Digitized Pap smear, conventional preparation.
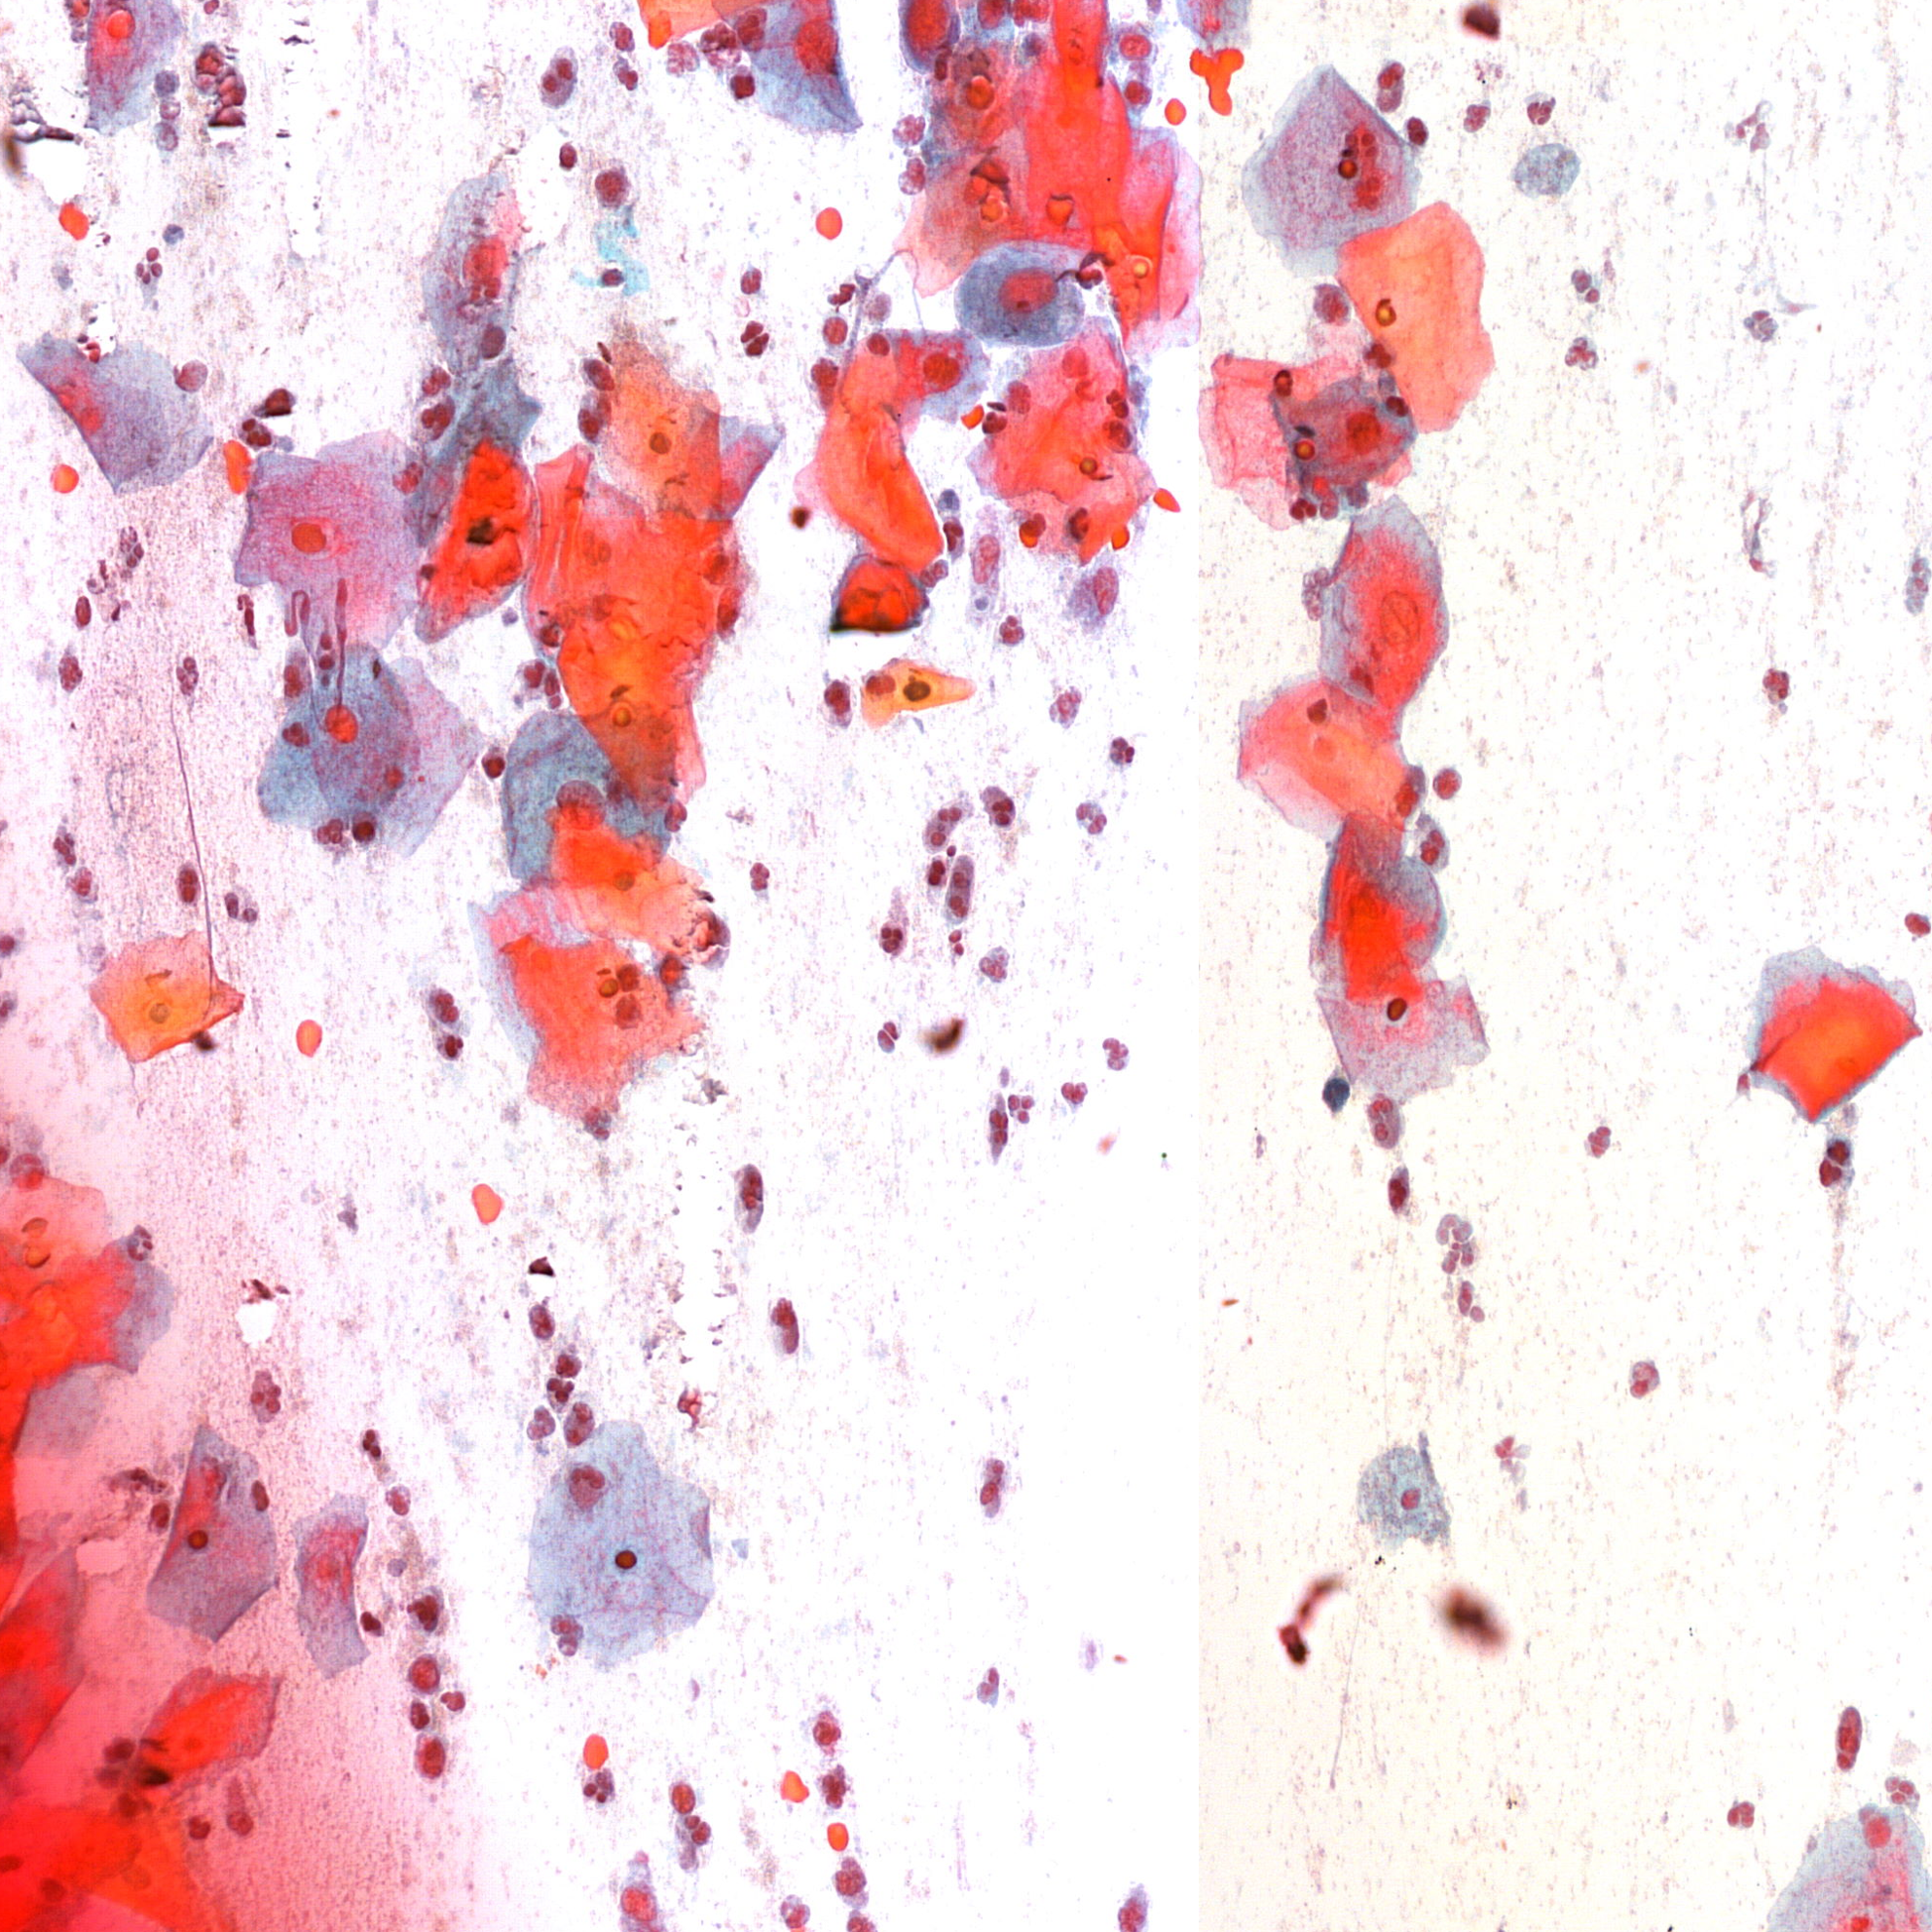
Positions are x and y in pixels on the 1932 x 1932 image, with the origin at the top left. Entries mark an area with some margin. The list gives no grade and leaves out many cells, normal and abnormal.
Negative for intraepithelial lesion or malignancy (NILM) at x=1051, y=203
Negative for intraepithelial lesion or malignancy (NILM) at x=1064, y=453
Negative for intraepithelial lesion or malignancy (NILM) at x=878, y=499
Negative for intraepithelial lesion or malignancy (NILM) at x=626, y=1573